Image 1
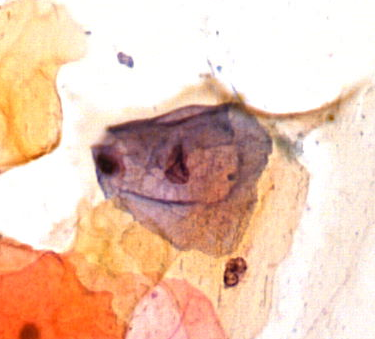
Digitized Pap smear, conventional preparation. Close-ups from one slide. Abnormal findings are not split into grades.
Normal, NILM.
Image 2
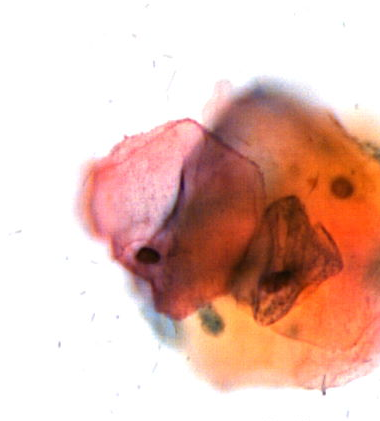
Normal, NILM.
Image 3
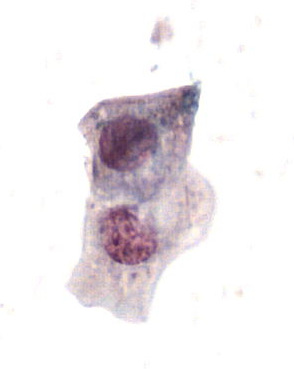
Interpretation: abnormal cells (epithelial cell abnormality).
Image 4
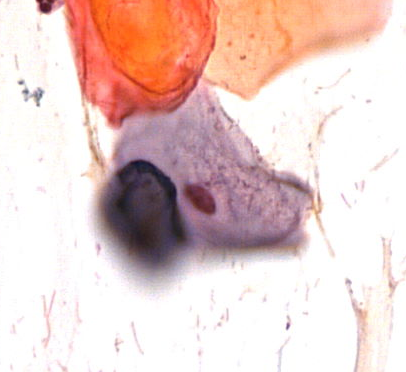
Interpretation: normal, NILM.
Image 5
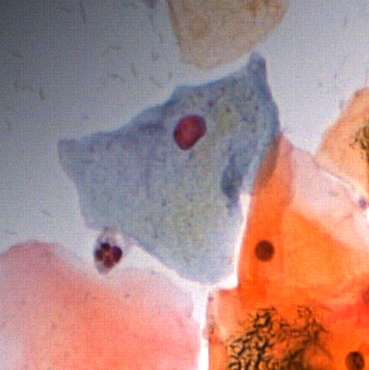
Interpretation: normal, NILM.
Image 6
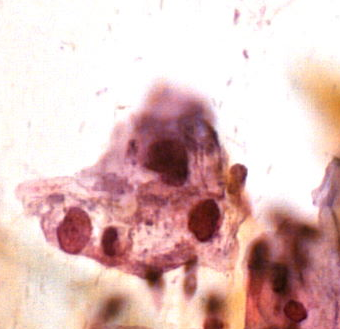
Abnormal cells (epithelial cell abnormality).